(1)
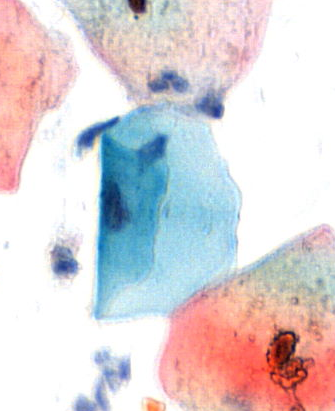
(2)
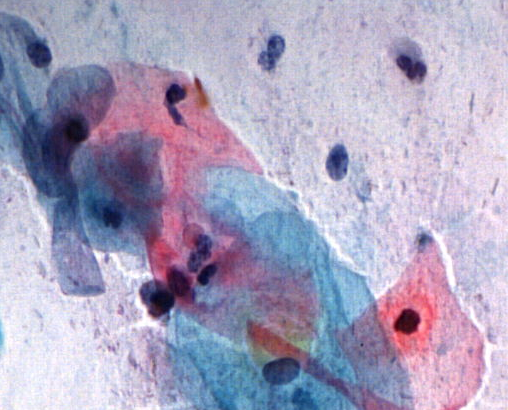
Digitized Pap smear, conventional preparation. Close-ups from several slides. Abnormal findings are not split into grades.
{"image_1": "normal cells (NILM)", "image_2": "normal cells (NILM)"}